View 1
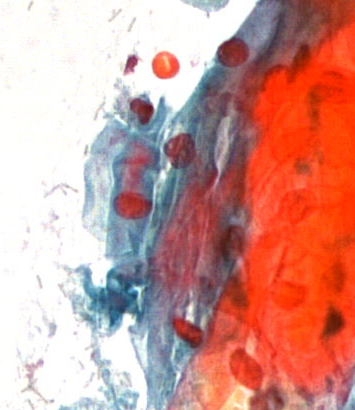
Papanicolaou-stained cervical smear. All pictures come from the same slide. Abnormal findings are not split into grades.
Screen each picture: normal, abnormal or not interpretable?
Negative for intraepithelial lesion or malignancy (NILM).
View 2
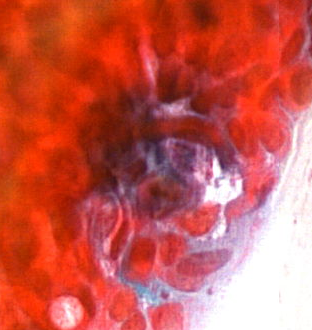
Read as epithelial cell abnormality.
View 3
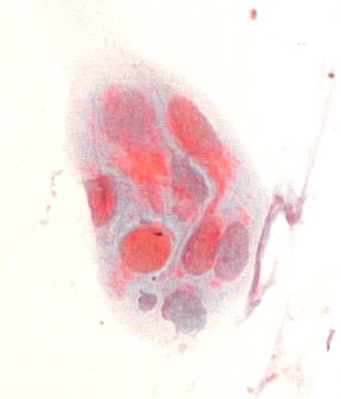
Epithelial cell abnormality.
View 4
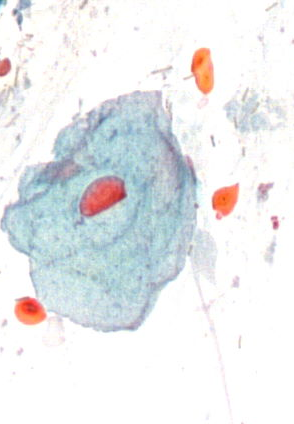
Seen here: negative for intraepithelial lesion or malignancy (NILM).
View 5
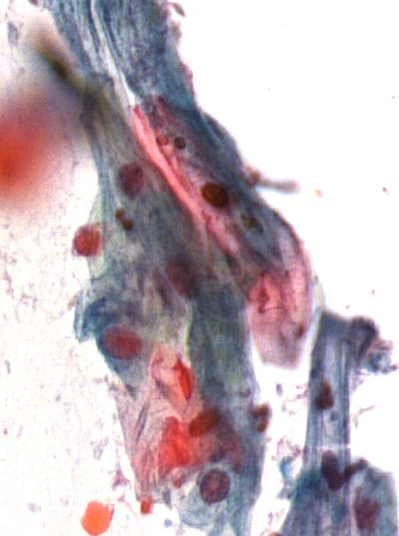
Classified as negative for intraepithelial lesion or malignancy (NILM).